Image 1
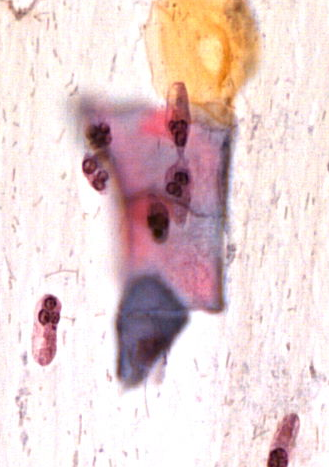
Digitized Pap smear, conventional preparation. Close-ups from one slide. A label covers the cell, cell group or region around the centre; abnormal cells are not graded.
Classified as no epithelial abnormality (NILM).
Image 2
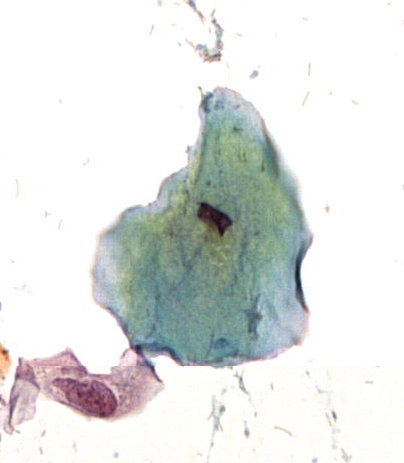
Classified as no epithelial abnormality (NILM).
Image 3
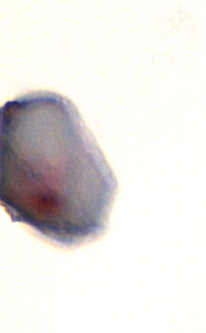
Read as unsuitable for assessment.
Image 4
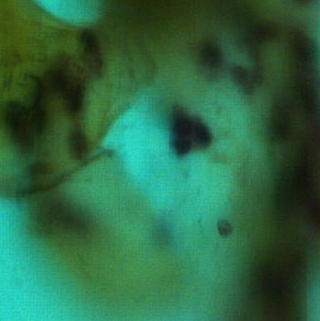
Classified as unsuitable for assessment.
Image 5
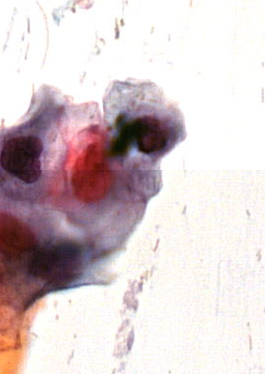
Interpretation: abnormal epithelial cells.
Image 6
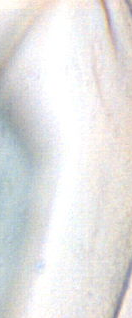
Interpretation: unsuitable for assessment.
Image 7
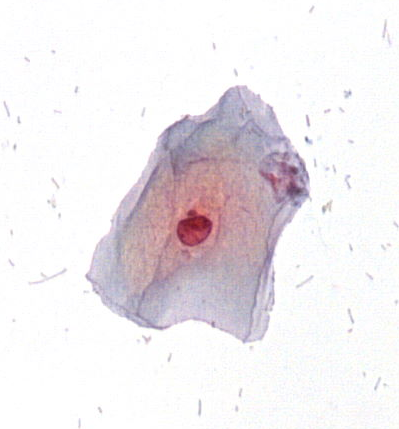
Classified as no epithelial abnormality (NILM).
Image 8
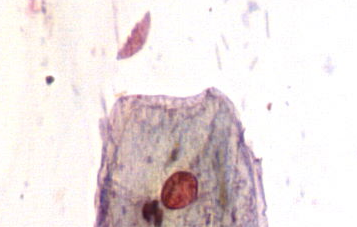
Classified as no epithelial abnormality (NILM).